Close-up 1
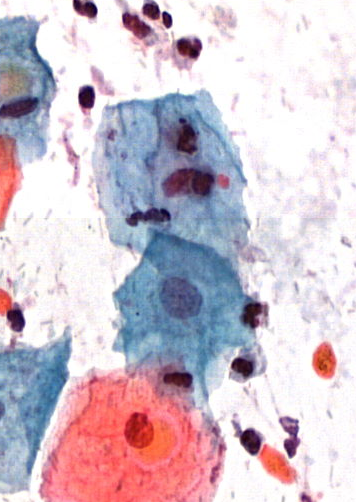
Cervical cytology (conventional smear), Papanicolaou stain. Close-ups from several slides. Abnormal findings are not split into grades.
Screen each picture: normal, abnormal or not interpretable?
Read as normal cells (NILM).
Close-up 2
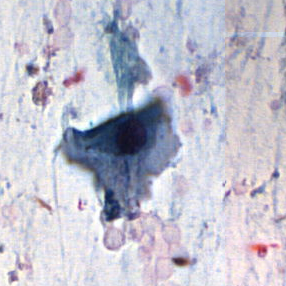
Read as not interpretable.
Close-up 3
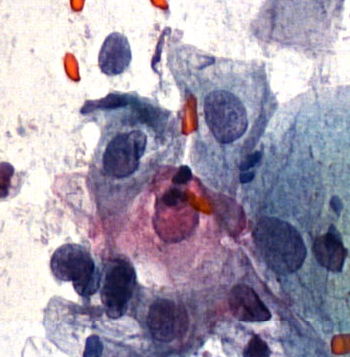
Interpretation: abnormal epithelial cells.
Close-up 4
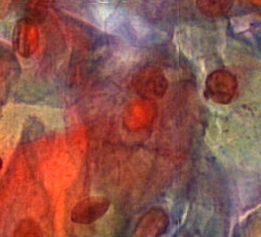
Interpretation: normal cells (NILM).
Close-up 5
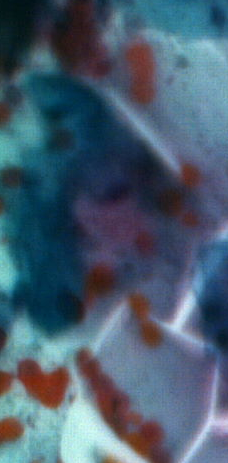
Not interpretable.
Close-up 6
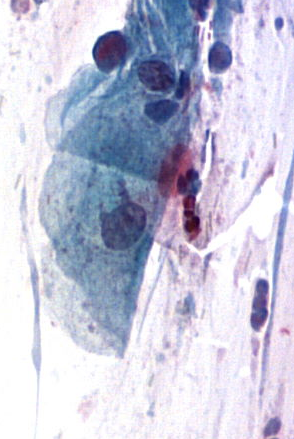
Read as not interpretable.